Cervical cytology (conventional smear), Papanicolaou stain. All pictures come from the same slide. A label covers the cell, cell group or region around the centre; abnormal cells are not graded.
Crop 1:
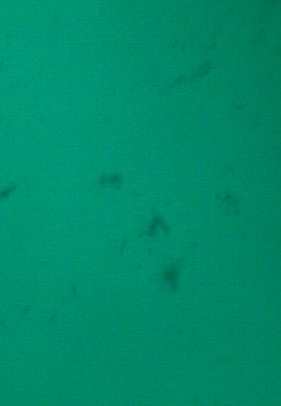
{"screening_result": "not interpretable"}
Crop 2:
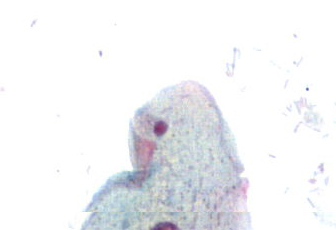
{"screening_result": "not interpretable"}
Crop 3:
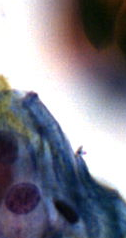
{"screening_result": "not interpretable"}
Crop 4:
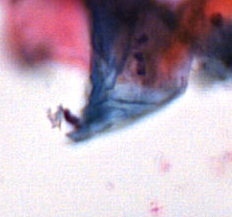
{"screening_result": "not interpretable"}
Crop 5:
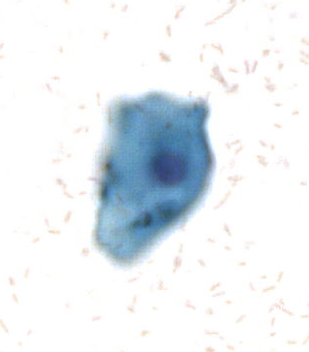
{"screening_result": "not interpretable"}
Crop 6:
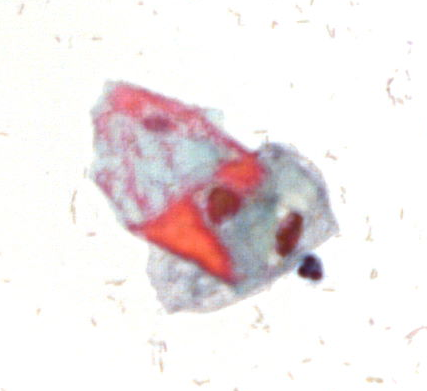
{"screening_result": "not interpretable"}
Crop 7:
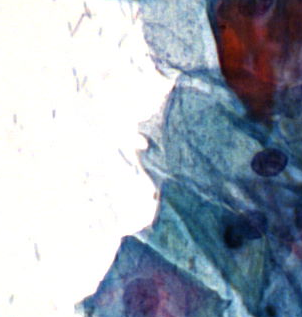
{"screening_result": "not interpretable"}
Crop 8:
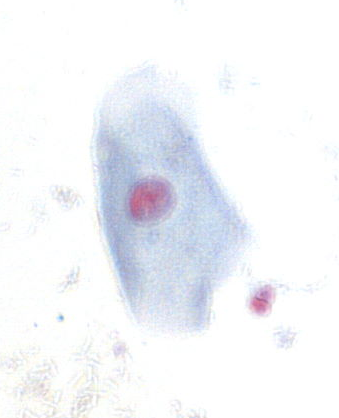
{"screening_result": "not interpretable"}